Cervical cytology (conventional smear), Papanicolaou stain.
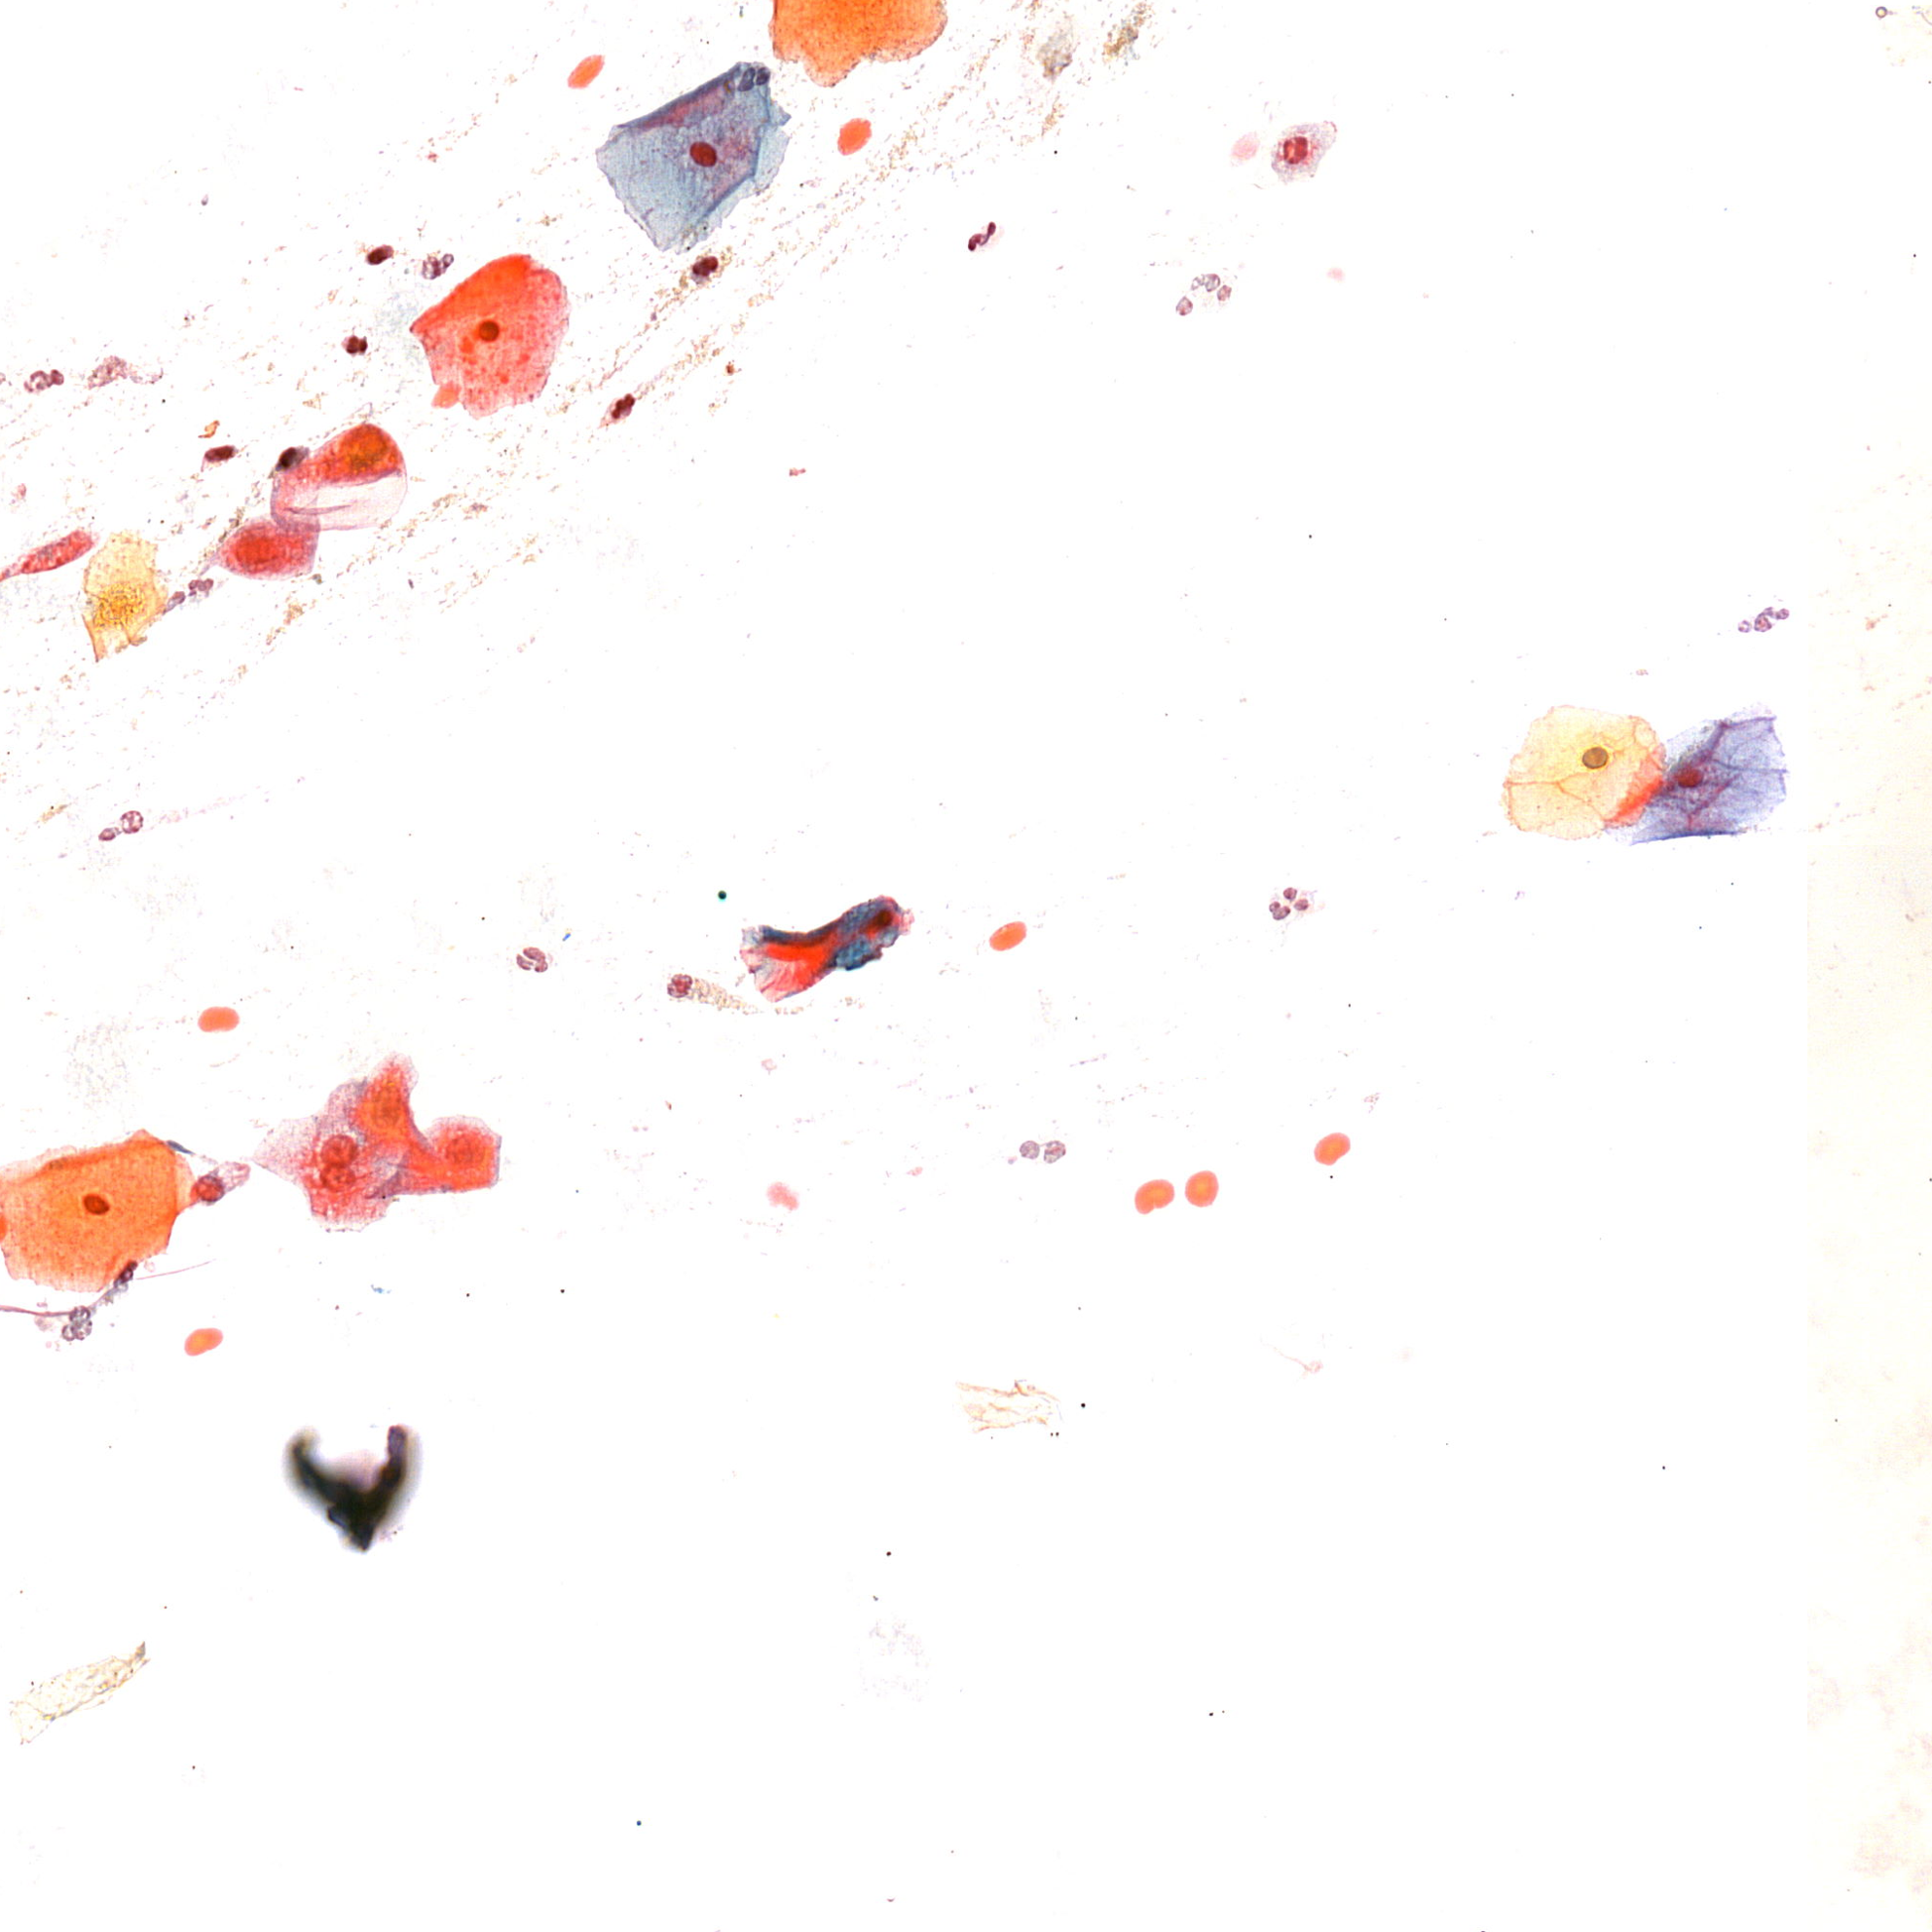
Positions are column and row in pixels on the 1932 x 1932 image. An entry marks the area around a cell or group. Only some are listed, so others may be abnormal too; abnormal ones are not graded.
Abnormal epithelial cells: column 373, row 1152
No epithelial abnormality (NILM): column 694, row 137; column 498, row 331; column 1537, row 736; column 1608, row 780; column 126, row 1218